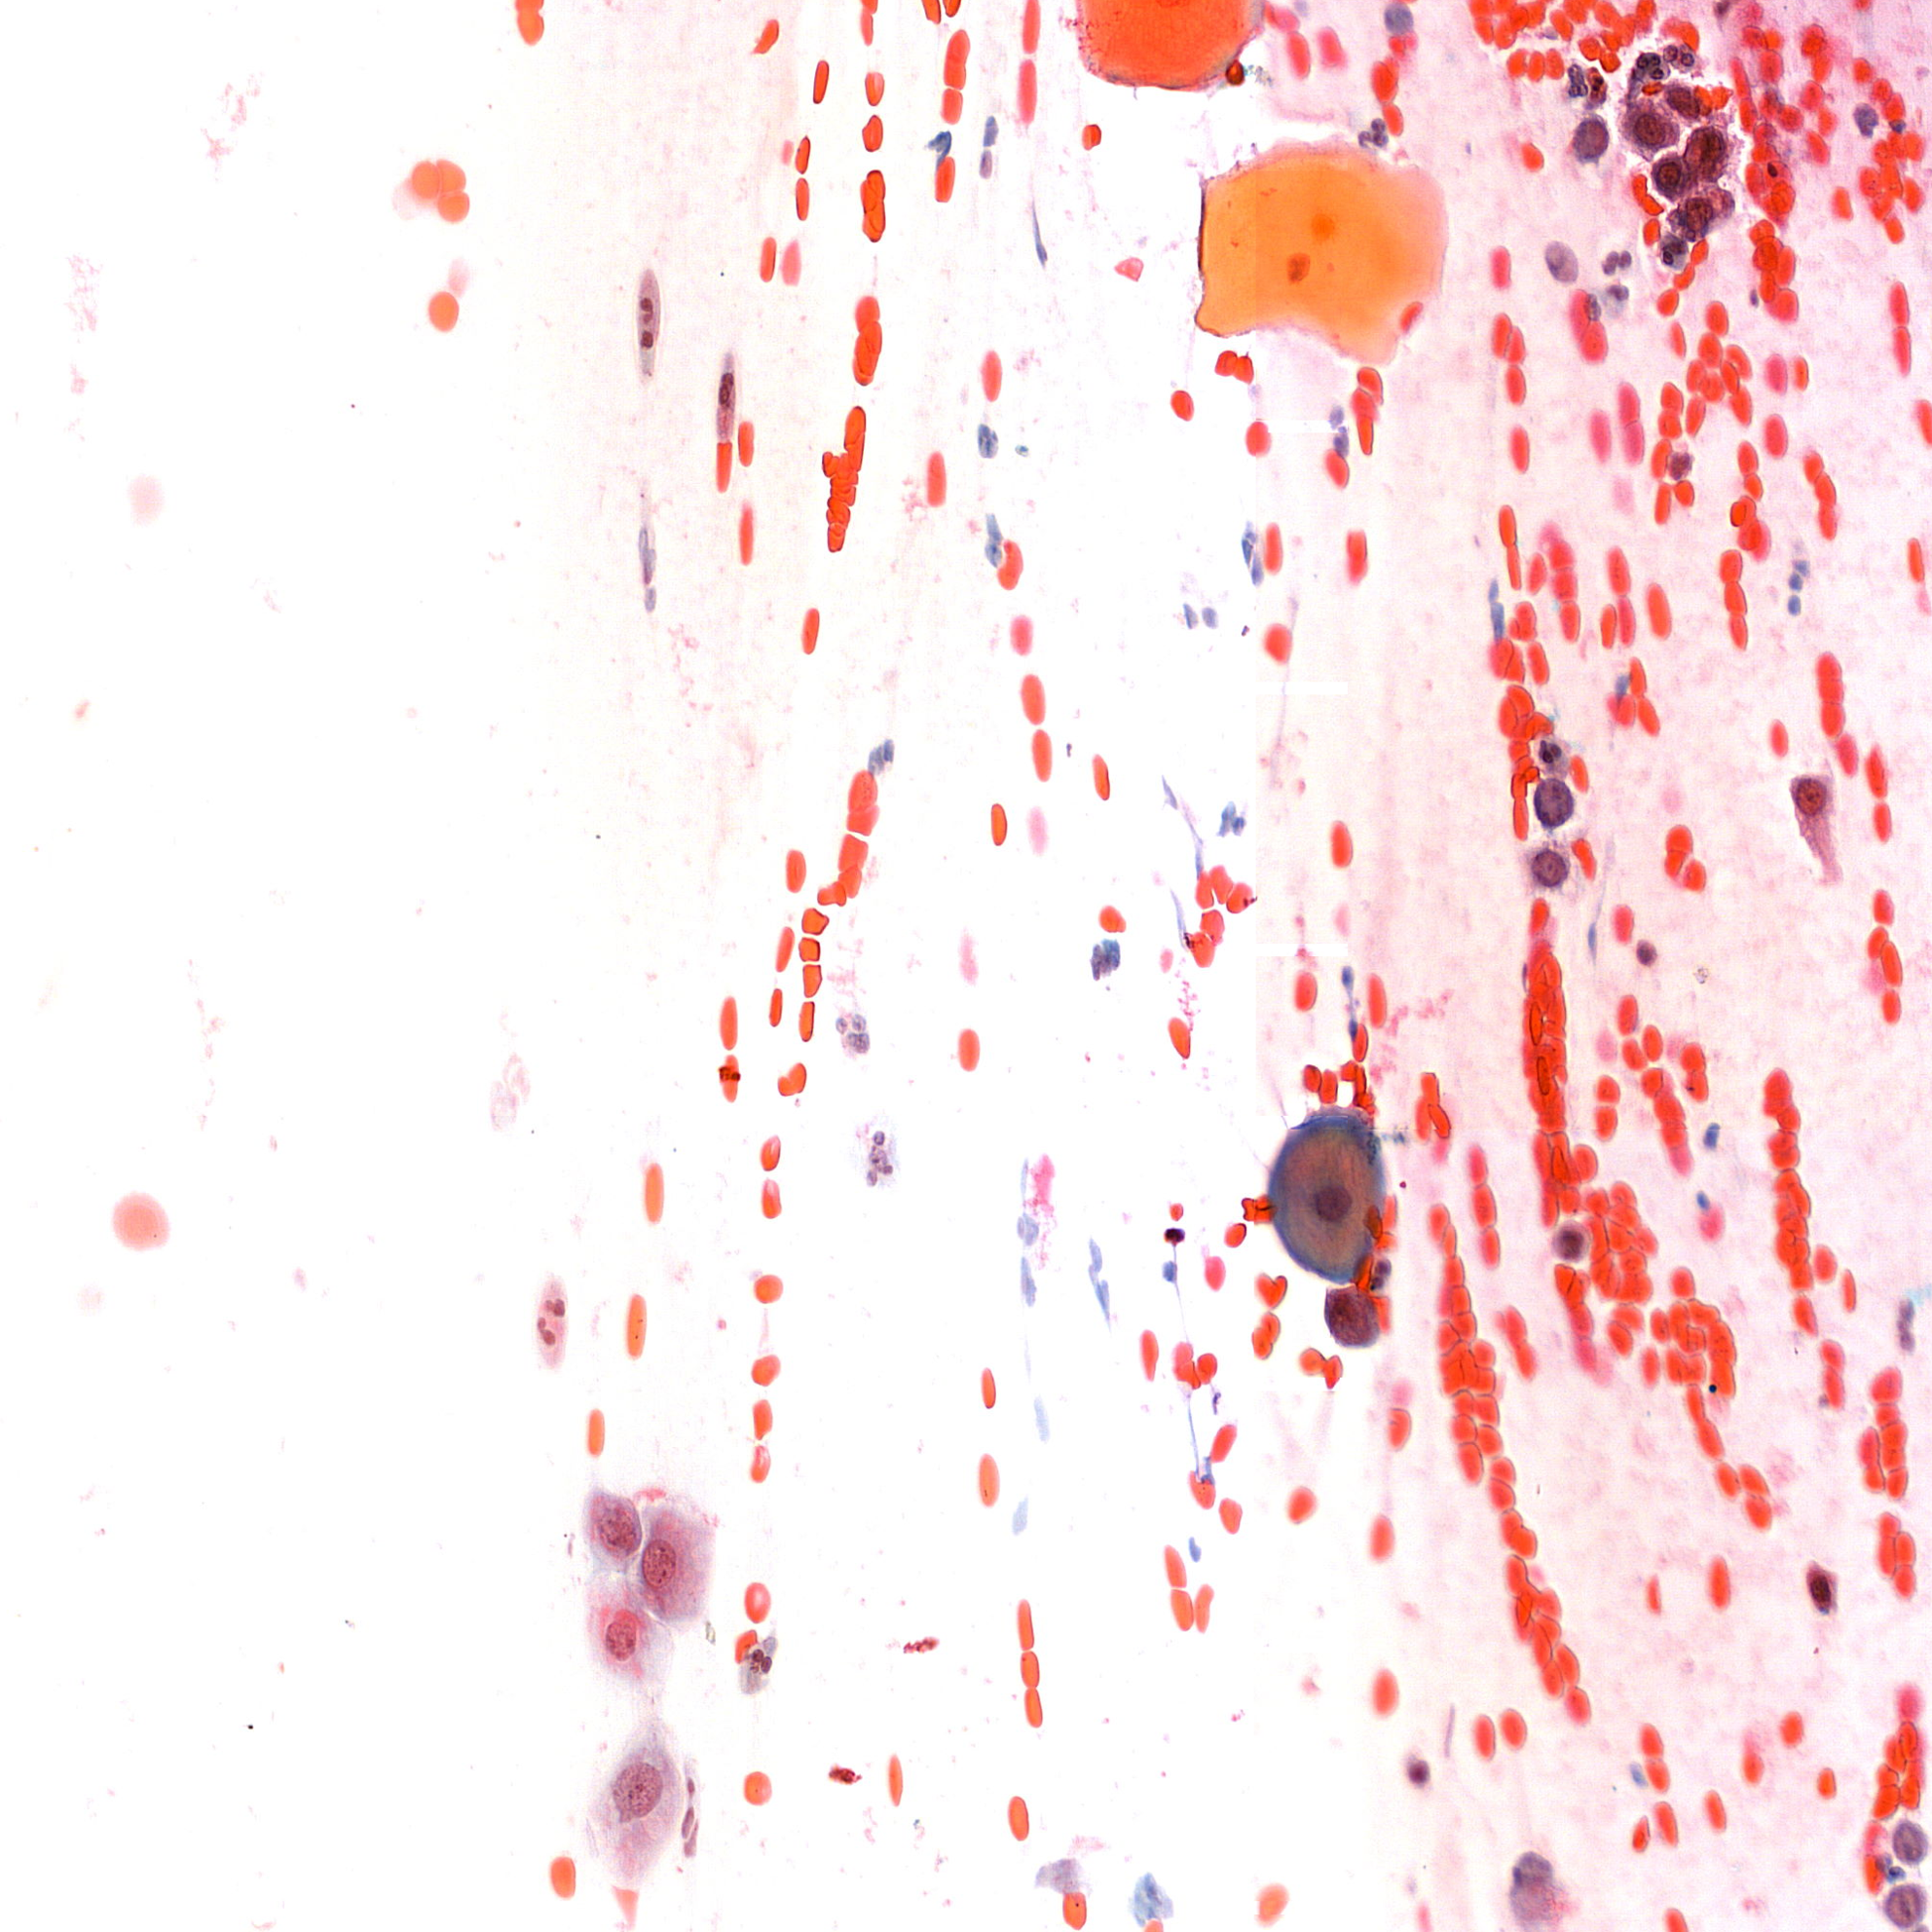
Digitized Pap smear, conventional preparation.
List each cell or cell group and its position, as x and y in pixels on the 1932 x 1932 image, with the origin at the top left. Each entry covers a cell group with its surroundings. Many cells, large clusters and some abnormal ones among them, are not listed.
1. Normal cells (NILM): x=1311, y=257
2. Normal cells (NILM): x=1341, y=1215
3. Normal cells (NILM): x=646, y=1569
4. Abnormal epithelial cells: x=648, y=1820